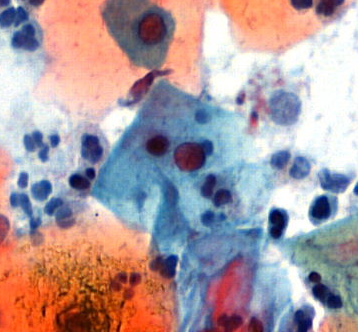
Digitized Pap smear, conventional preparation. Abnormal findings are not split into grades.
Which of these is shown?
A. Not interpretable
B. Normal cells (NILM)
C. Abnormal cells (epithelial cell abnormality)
A. Not interpretable